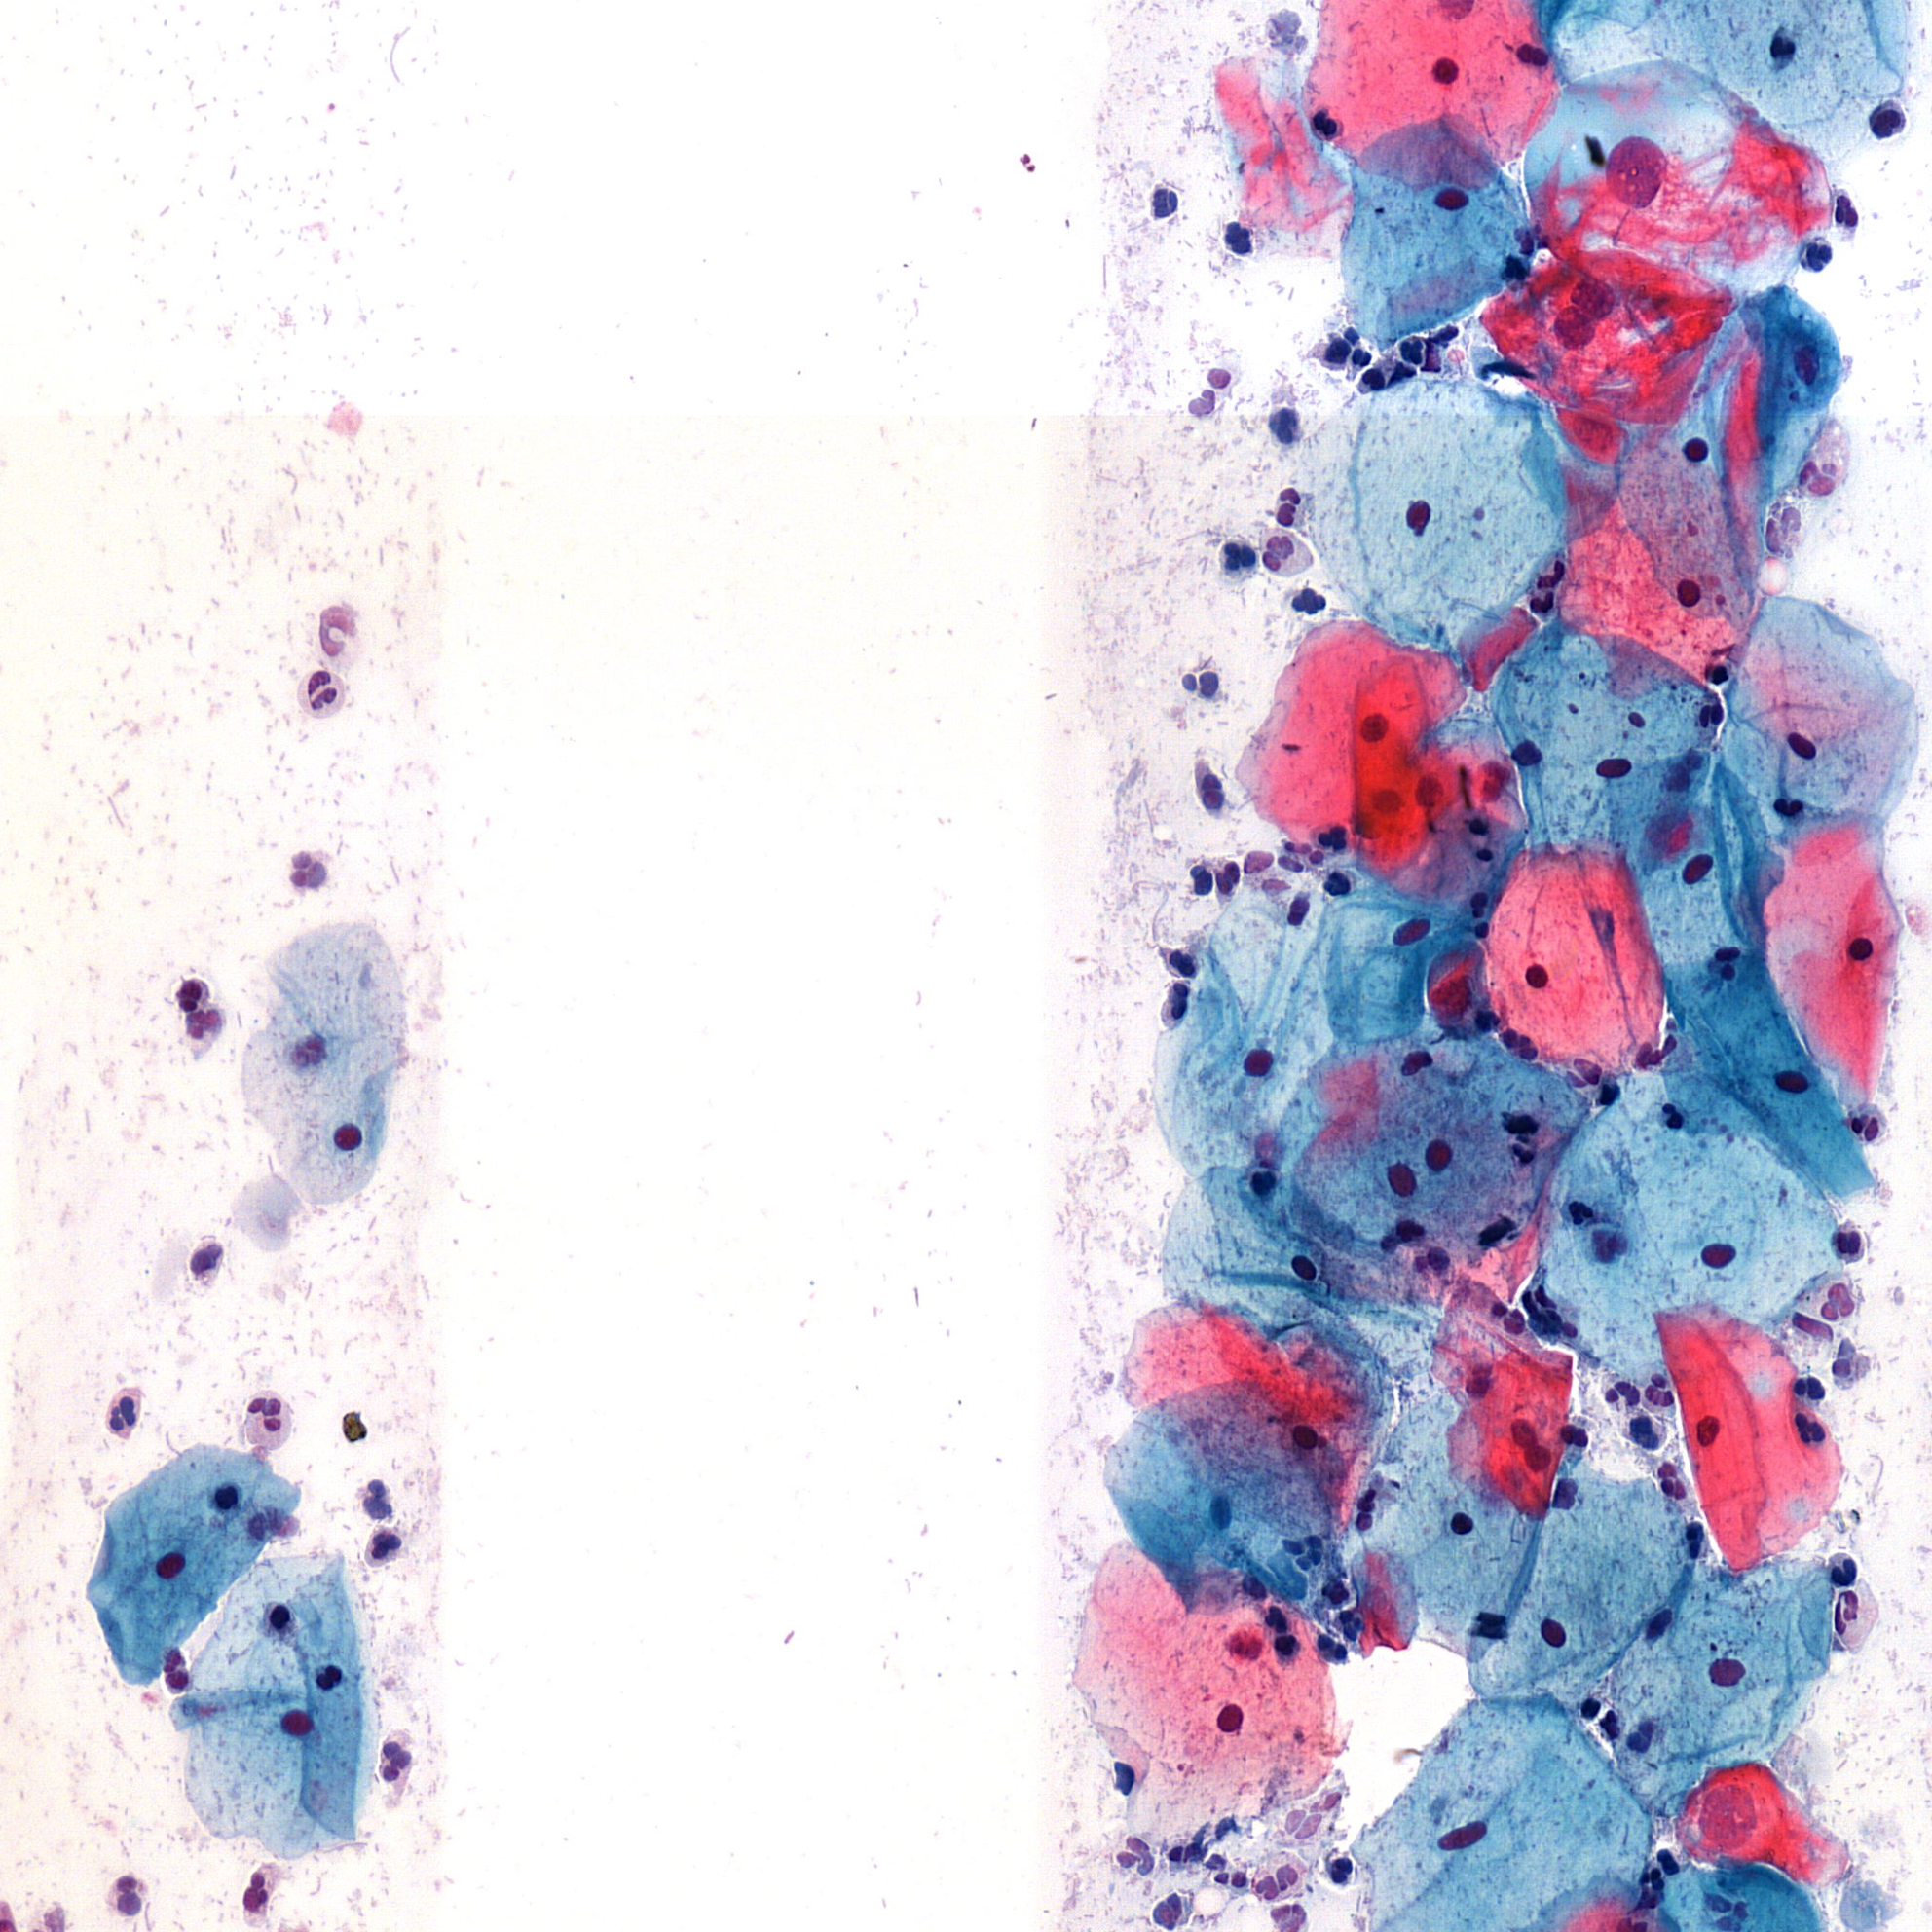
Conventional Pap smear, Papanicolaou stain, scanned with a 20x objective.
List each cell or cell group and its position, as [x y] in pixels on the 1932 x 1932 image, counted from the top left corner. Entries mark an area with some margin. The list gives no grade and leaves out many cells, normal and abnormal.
- [1523 21]: normal cells (NILM)
- [1424 226]: normal cells (NILM)
- [1797 360]: normal cells (NILM)
- [1377 753]: normal cells (NILM)
- [1515 1403]: normal cells (NILM)
- [1214 1716]: normal cells (NILM)